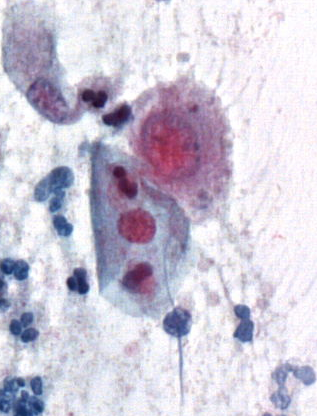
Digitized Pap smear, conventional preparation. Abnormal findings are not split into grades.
Interpretation: negative for intraepithelial lesion or malignancy (NILM).